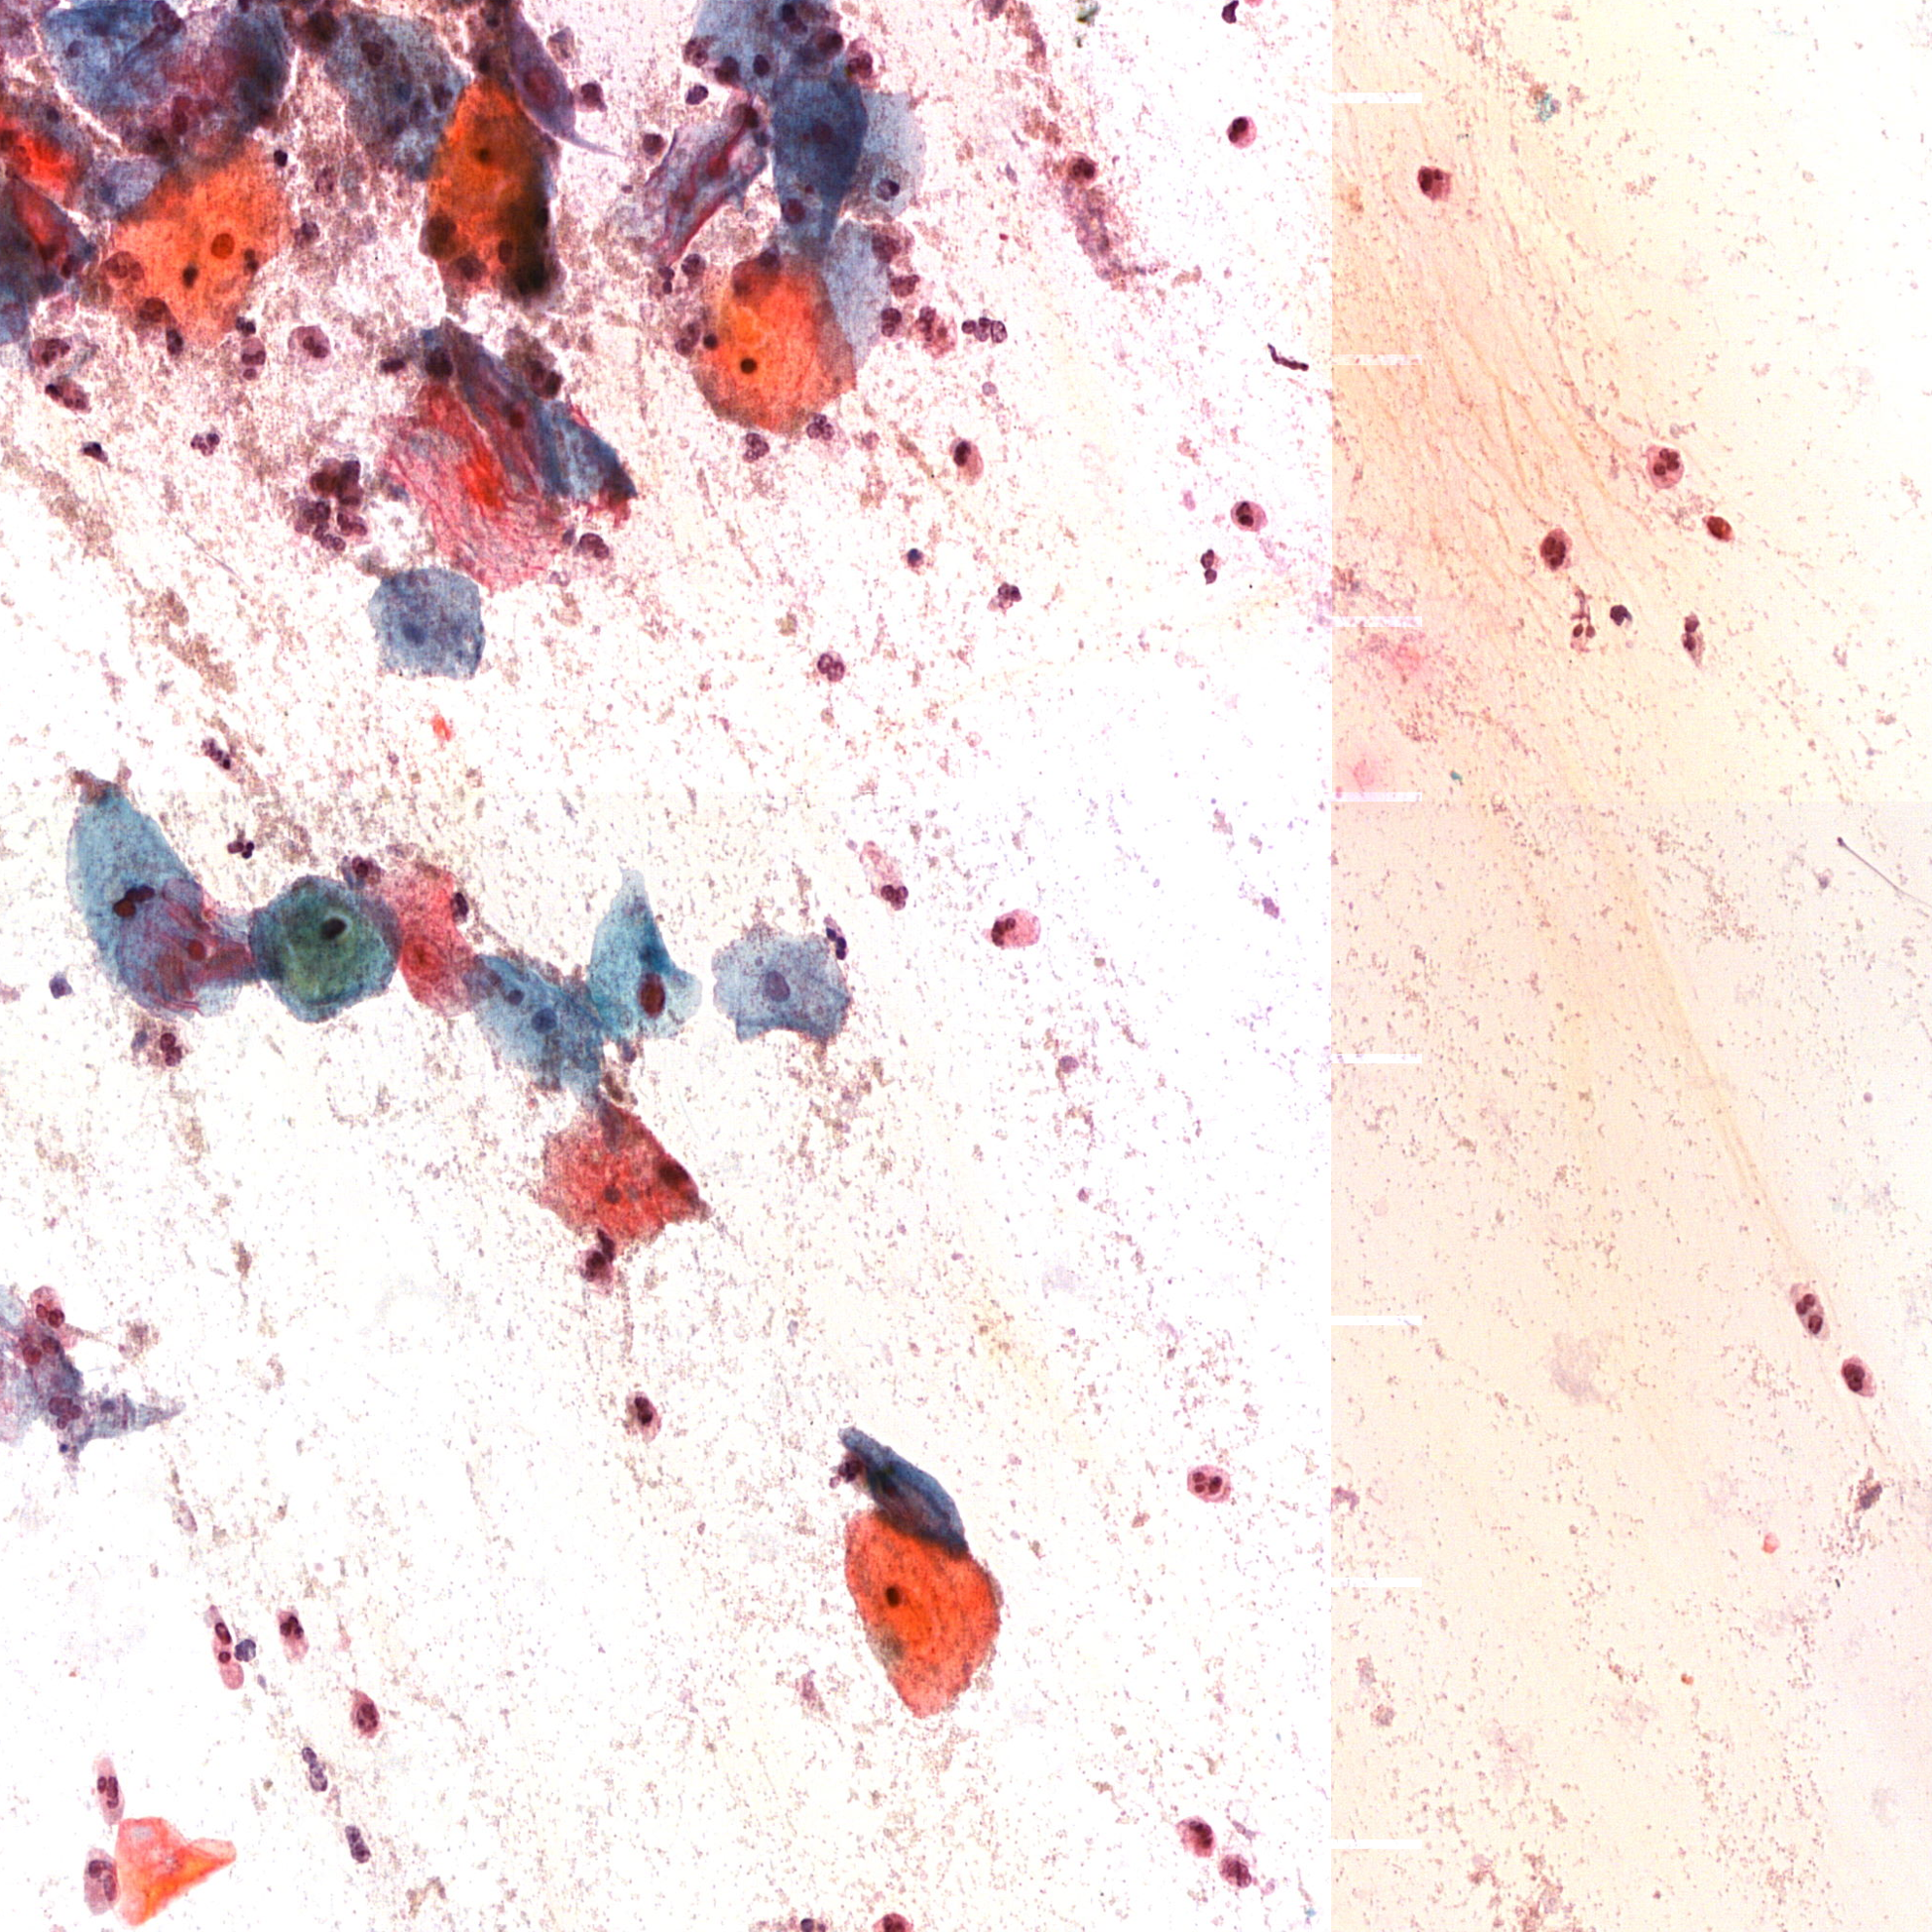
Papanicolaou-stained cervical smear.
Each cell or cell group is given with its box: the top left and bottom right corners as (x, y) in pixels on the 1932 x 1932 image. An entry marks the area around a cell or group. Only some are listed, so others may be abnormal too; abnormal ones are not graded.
1. Unsuitable for assessment: (282, 313), (600, 598)